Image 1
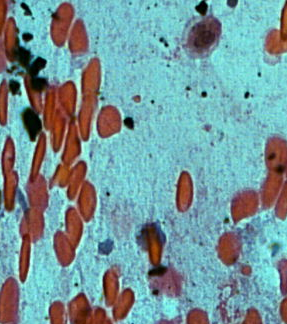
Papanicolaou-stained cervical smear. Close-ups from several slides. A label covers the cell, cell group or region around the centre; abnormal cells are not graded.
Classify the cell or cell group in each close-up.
Unsuitable for assessment.
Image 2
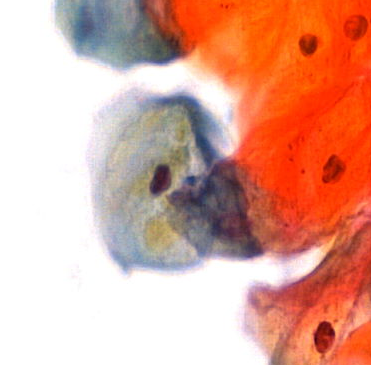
Seen here: negative for intraepithelial lesion or malignancy (NILM).
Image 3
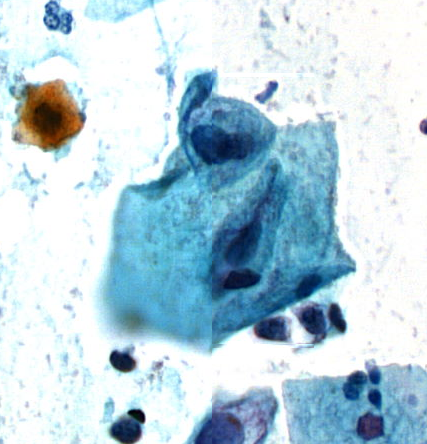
Interpretation: epithelial cell abnormality.